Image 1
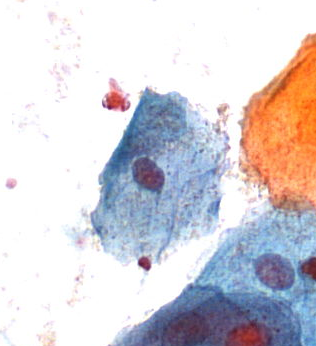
Digitized Pap smear, conventional preparation.
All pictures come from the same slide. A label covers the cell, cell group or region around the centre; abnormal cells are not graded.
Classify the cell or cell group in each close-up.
Seen here: normal cells (NILM).
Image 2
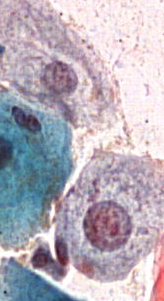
Read as epithelial cell abnormality.
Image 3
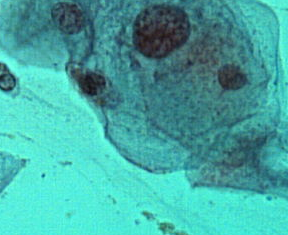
Seen here: epithelial cell abnormality.
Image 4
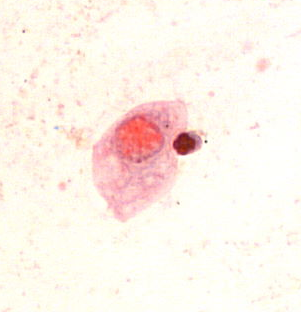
Interpretation: epithelial cell abnormality.
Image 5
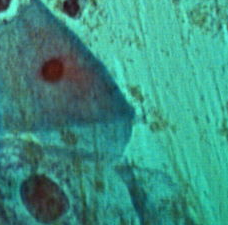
Classified as epithelial cell abnormality.
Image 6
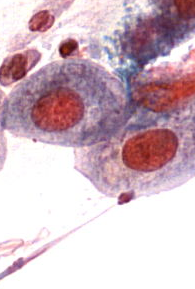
Seen here: epithelial cell abnormality.
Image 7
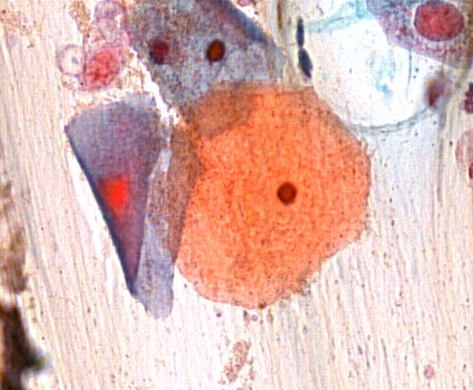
Read as epithelial cell abnormality.
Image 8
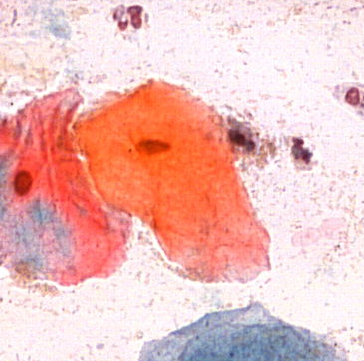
Normal cells (NILM).